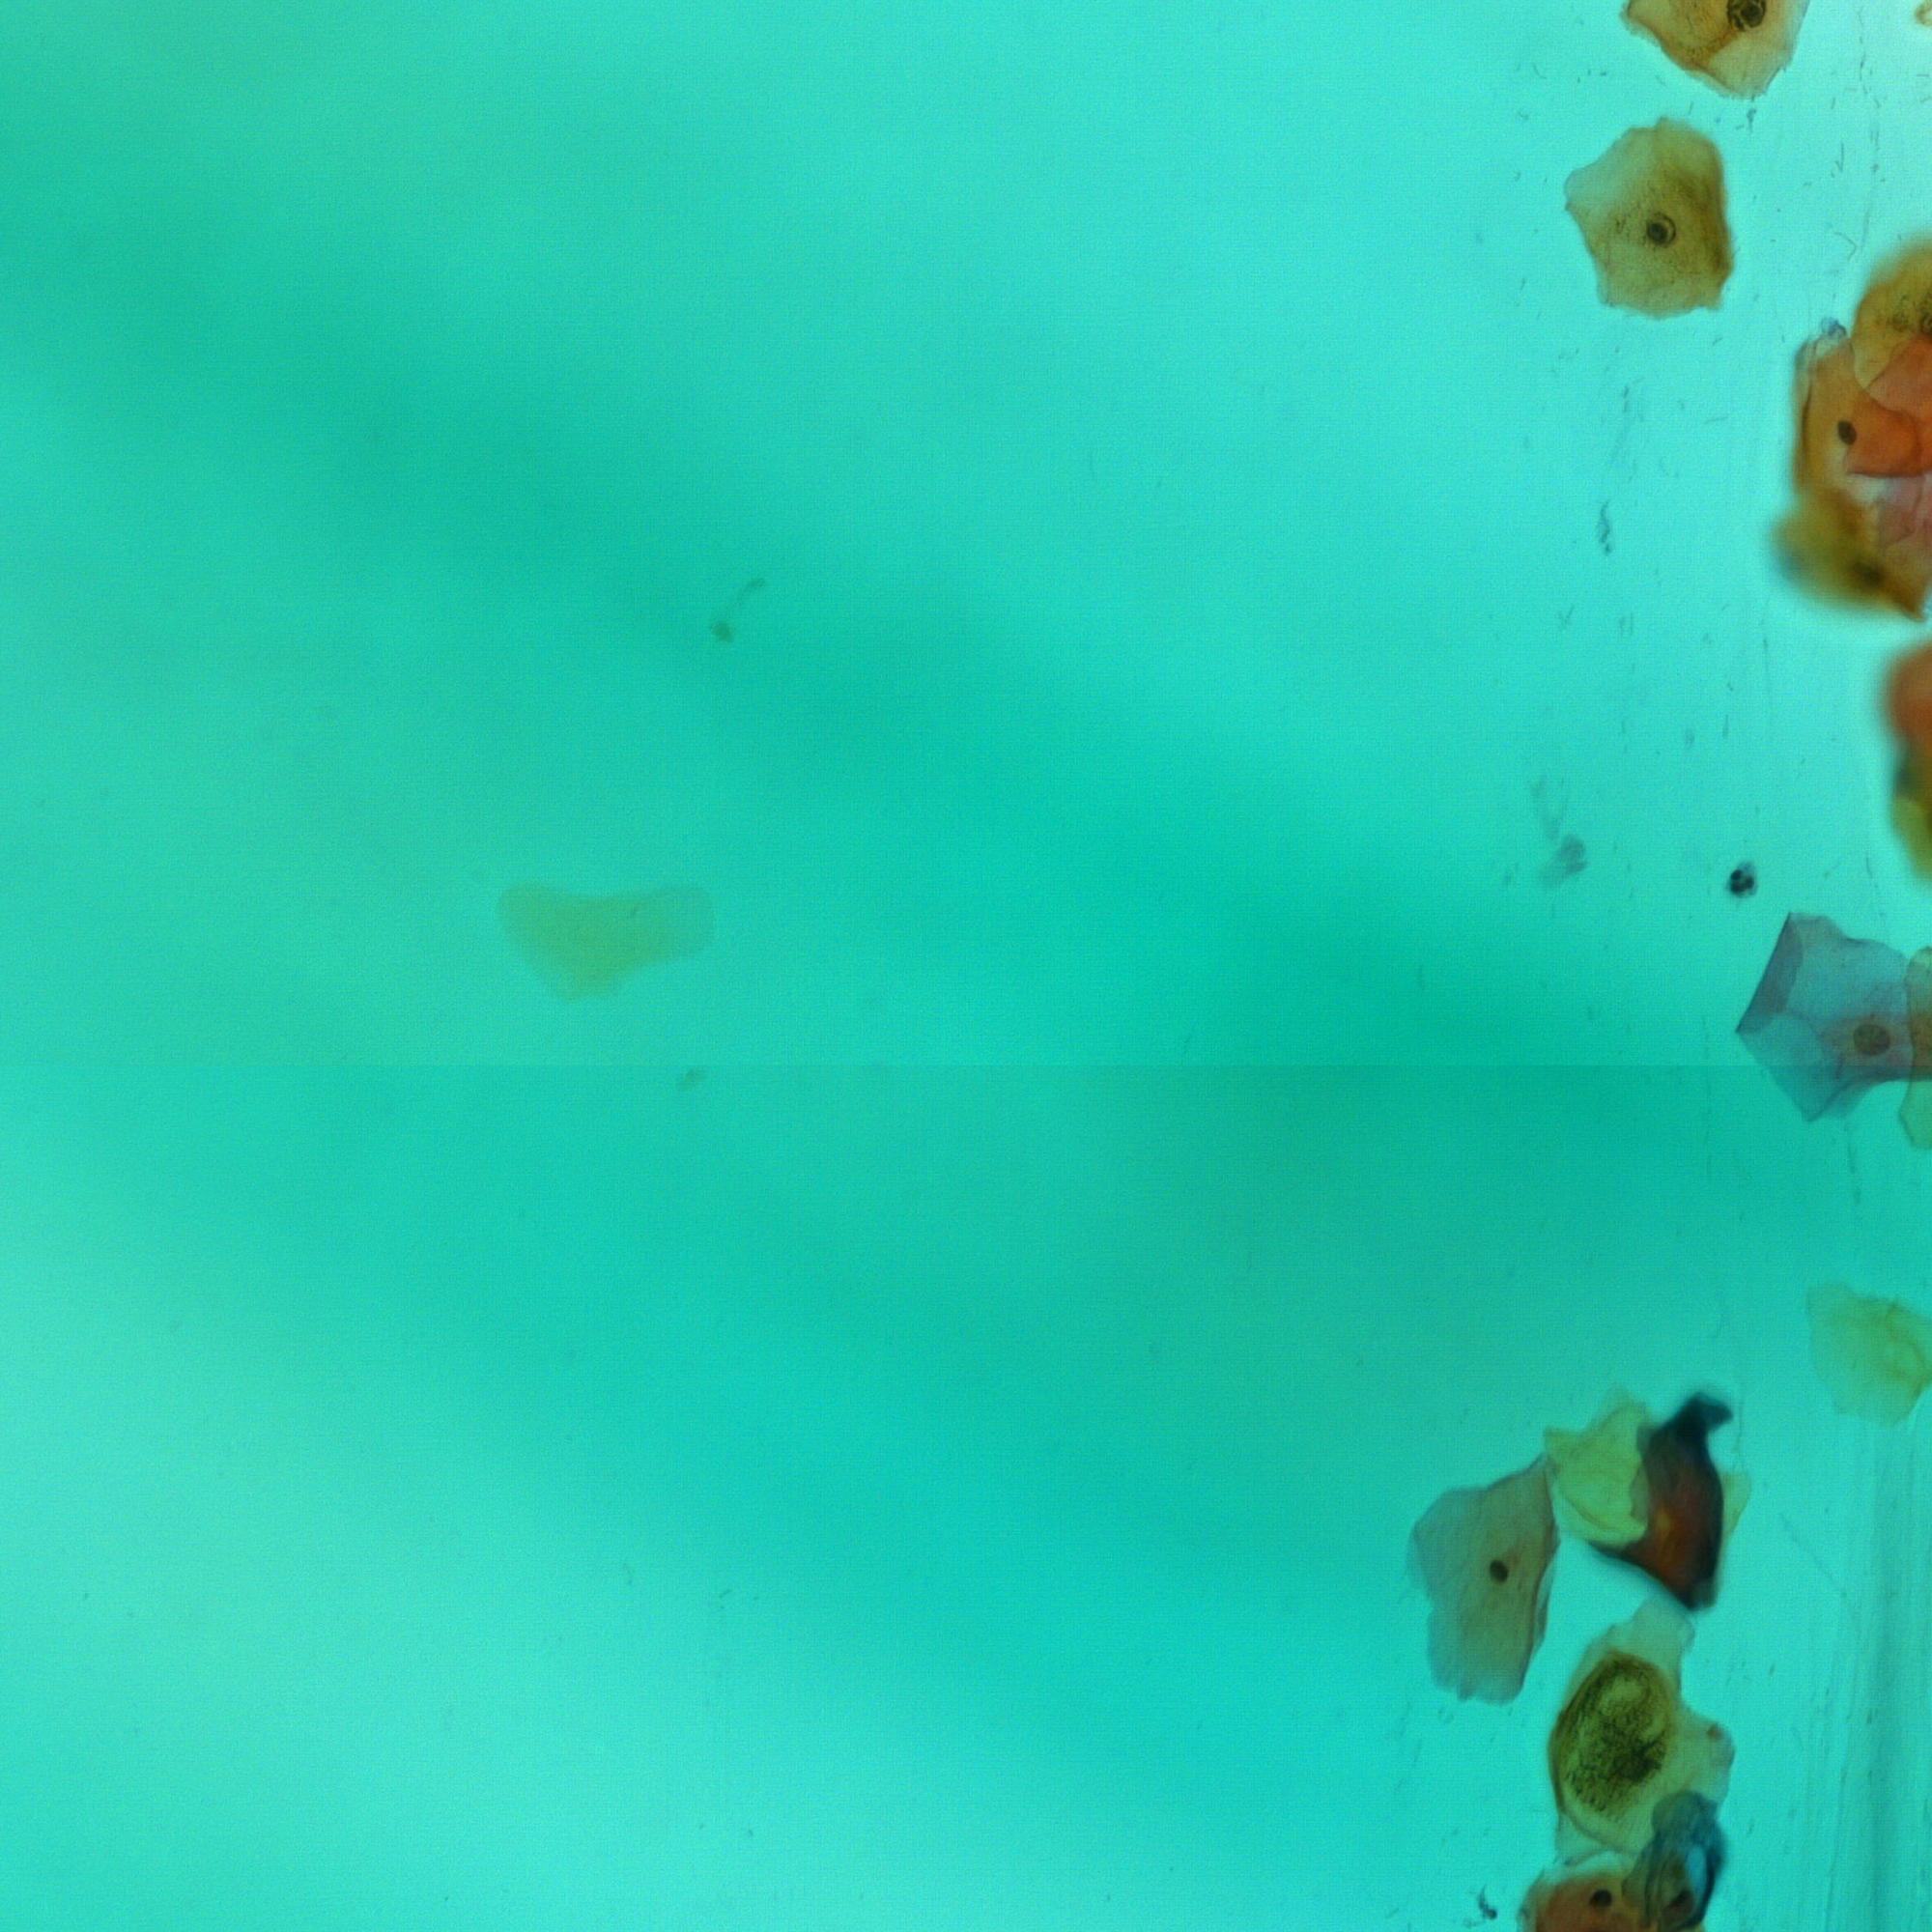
Papanicolaou-stained cervical smear.
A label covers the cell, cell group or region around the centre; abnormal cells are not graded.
{"screening_result": "not interpretable"}